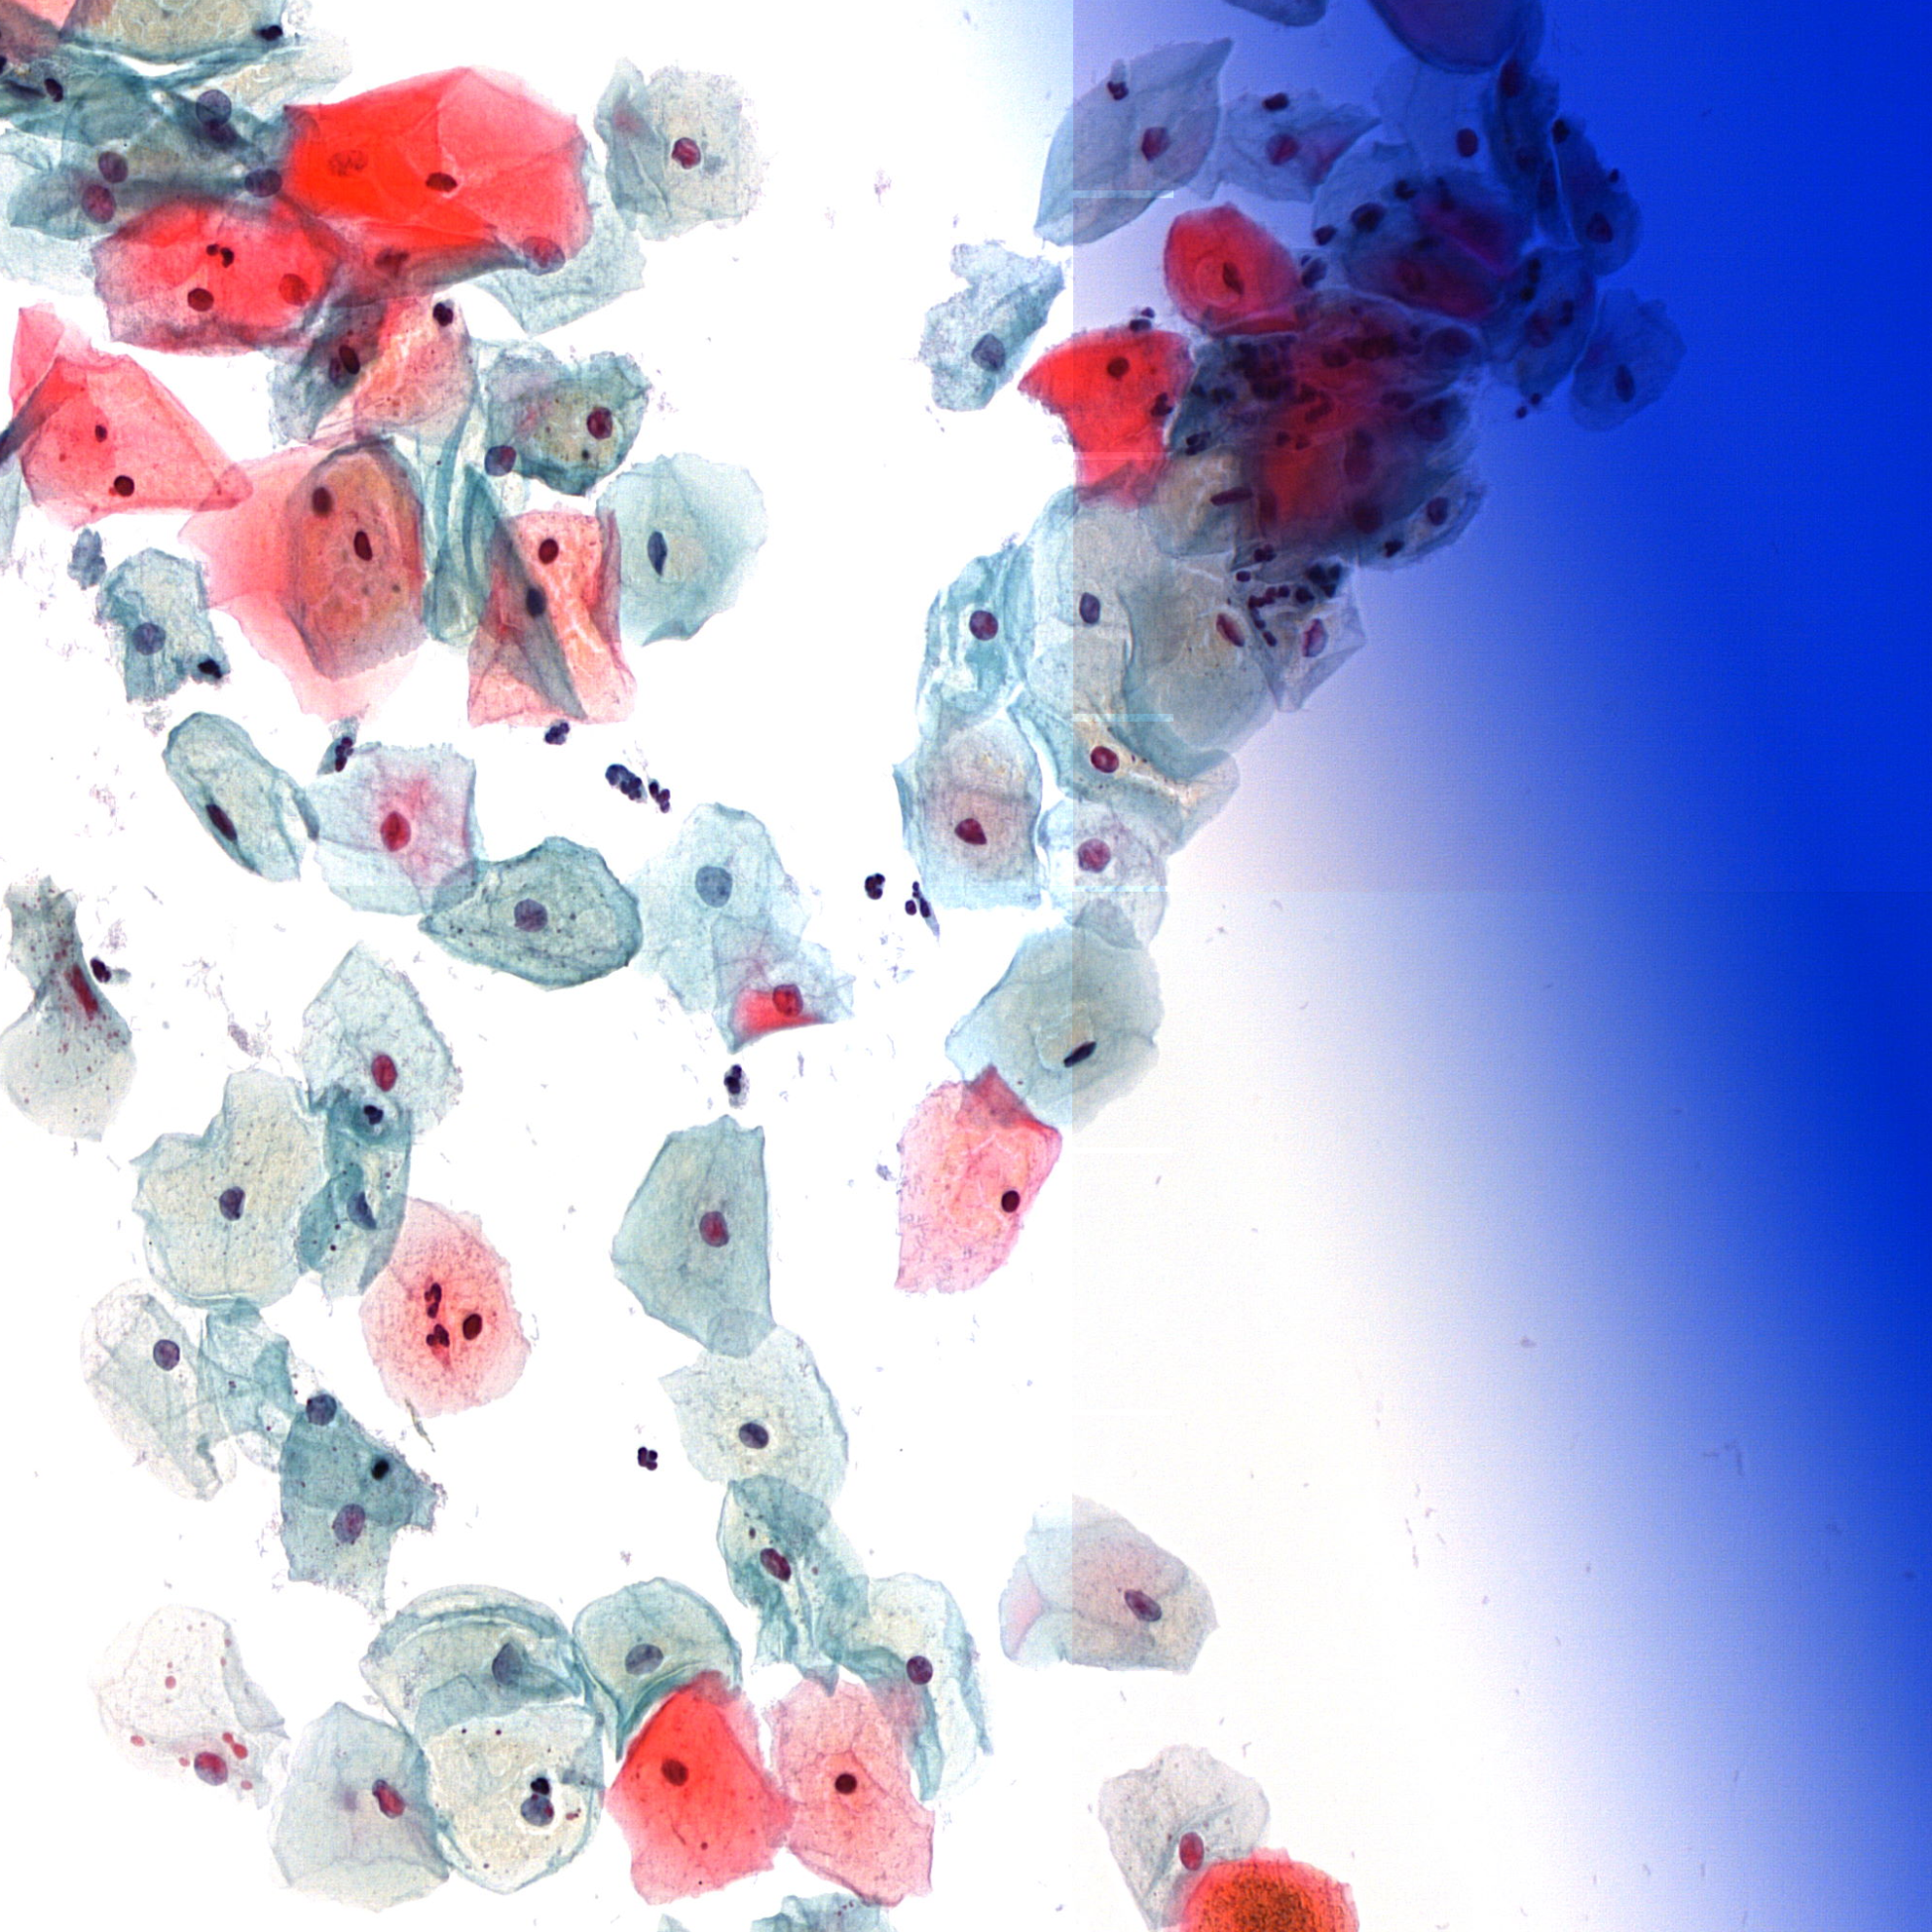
Cervical cytology (conventional smear), Papanicolaou stain.
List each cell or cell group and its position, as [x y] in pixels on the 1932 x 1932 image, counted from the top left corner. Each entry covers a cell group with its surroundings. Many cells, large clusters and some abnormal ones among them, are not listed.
Normal, NILM at [524 116]
Normal, NILM at [988 330]
Normal, NILM at [354 338]
Normal, NILM at [564 422]
Normal, NILM at [663 551]
Normal, NILM at [334 561]
Normal, NILM at [167 656]
Normal, NILM at [1182 699]
Normal, NILM at [232 796]
Normal, NILM at [969 815]
Normal, NILM at [1029 1096]
Normal, NILM at [693 1237]
Normal, NILM at [452 1315]
Normal, NILM at [359 1495]
Normal, NILM at [1109 1592]
Normal, NILM at [859 1764]
Normal, NILM at [404 1832]